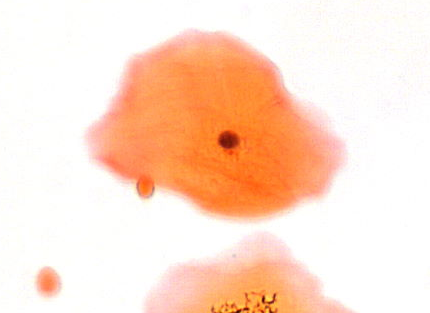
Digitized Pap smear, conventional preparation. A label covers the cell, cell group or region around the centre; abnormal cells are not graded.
Classified as no epithelial abnormality (NILM).